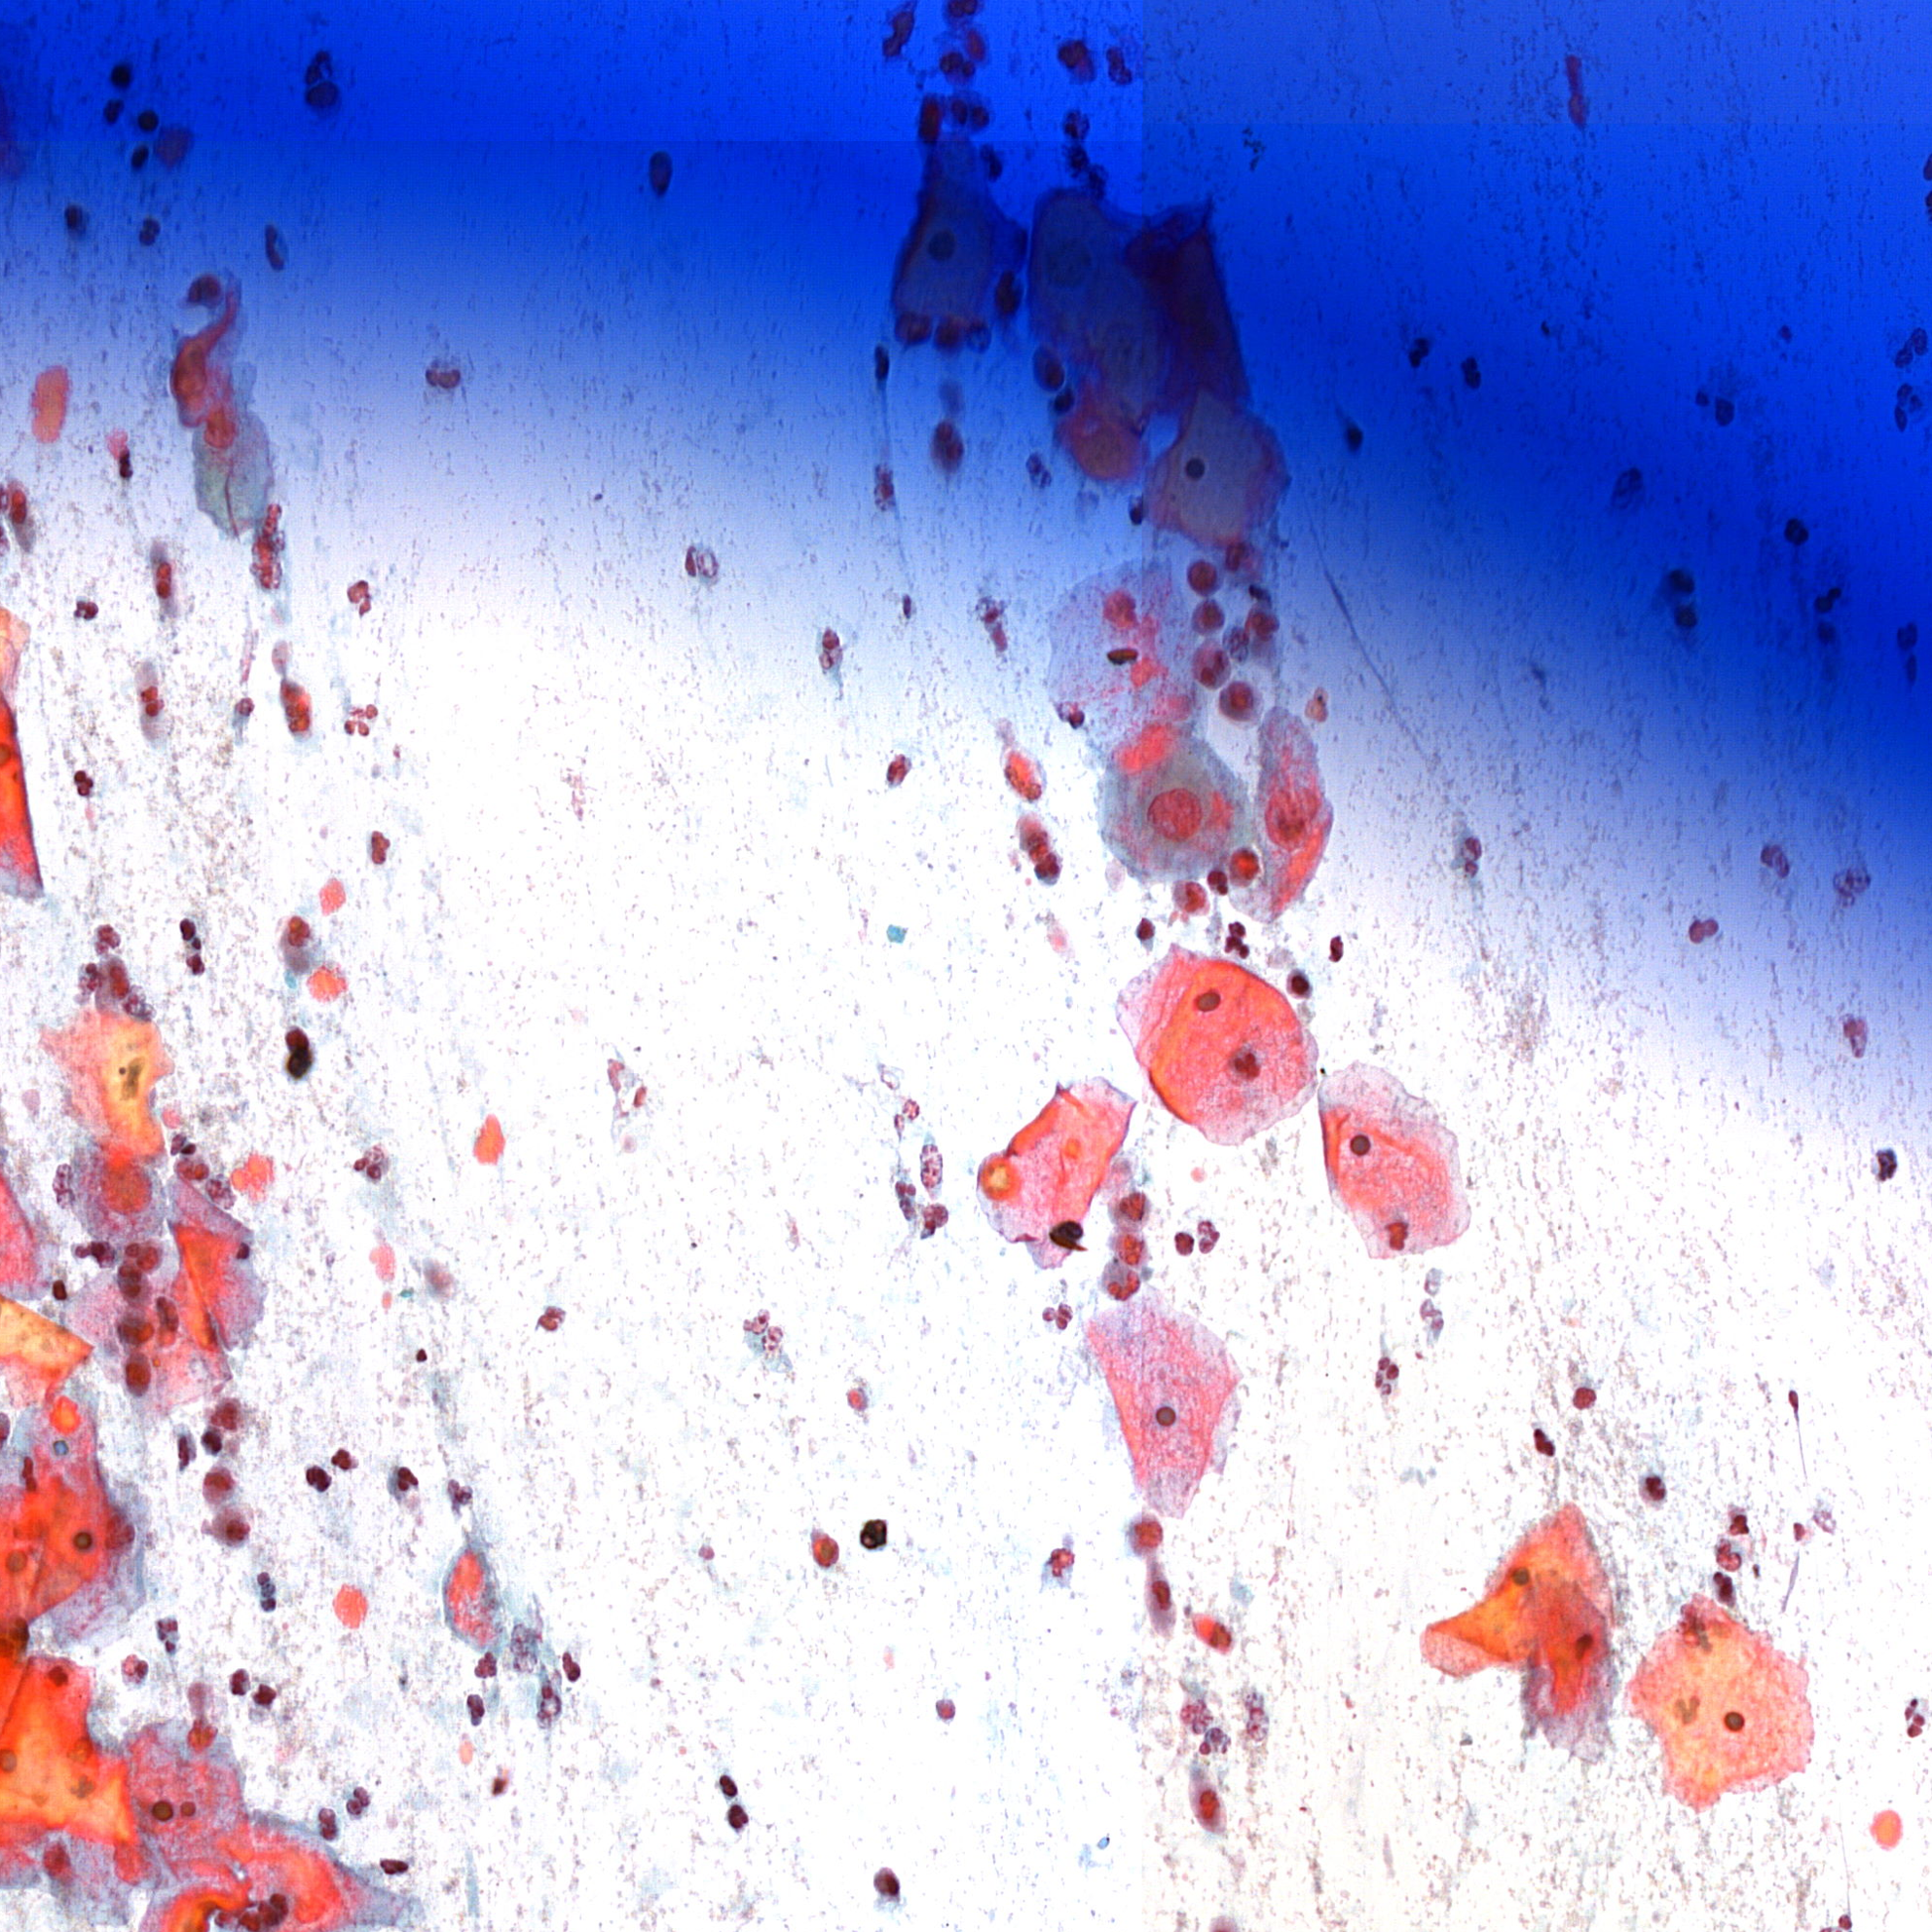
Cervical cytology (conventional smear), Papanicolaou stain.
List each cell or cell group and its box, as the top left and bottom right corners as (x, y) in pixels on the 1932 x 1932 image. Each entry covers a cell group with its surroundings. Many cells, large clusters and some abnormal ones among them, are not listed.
Abnormal epithelial cells: (1107, 685), (1443, 986)
Normal, NILM: (1557, 1508), (1910, 1892); (107, 1741), (464, 1932)